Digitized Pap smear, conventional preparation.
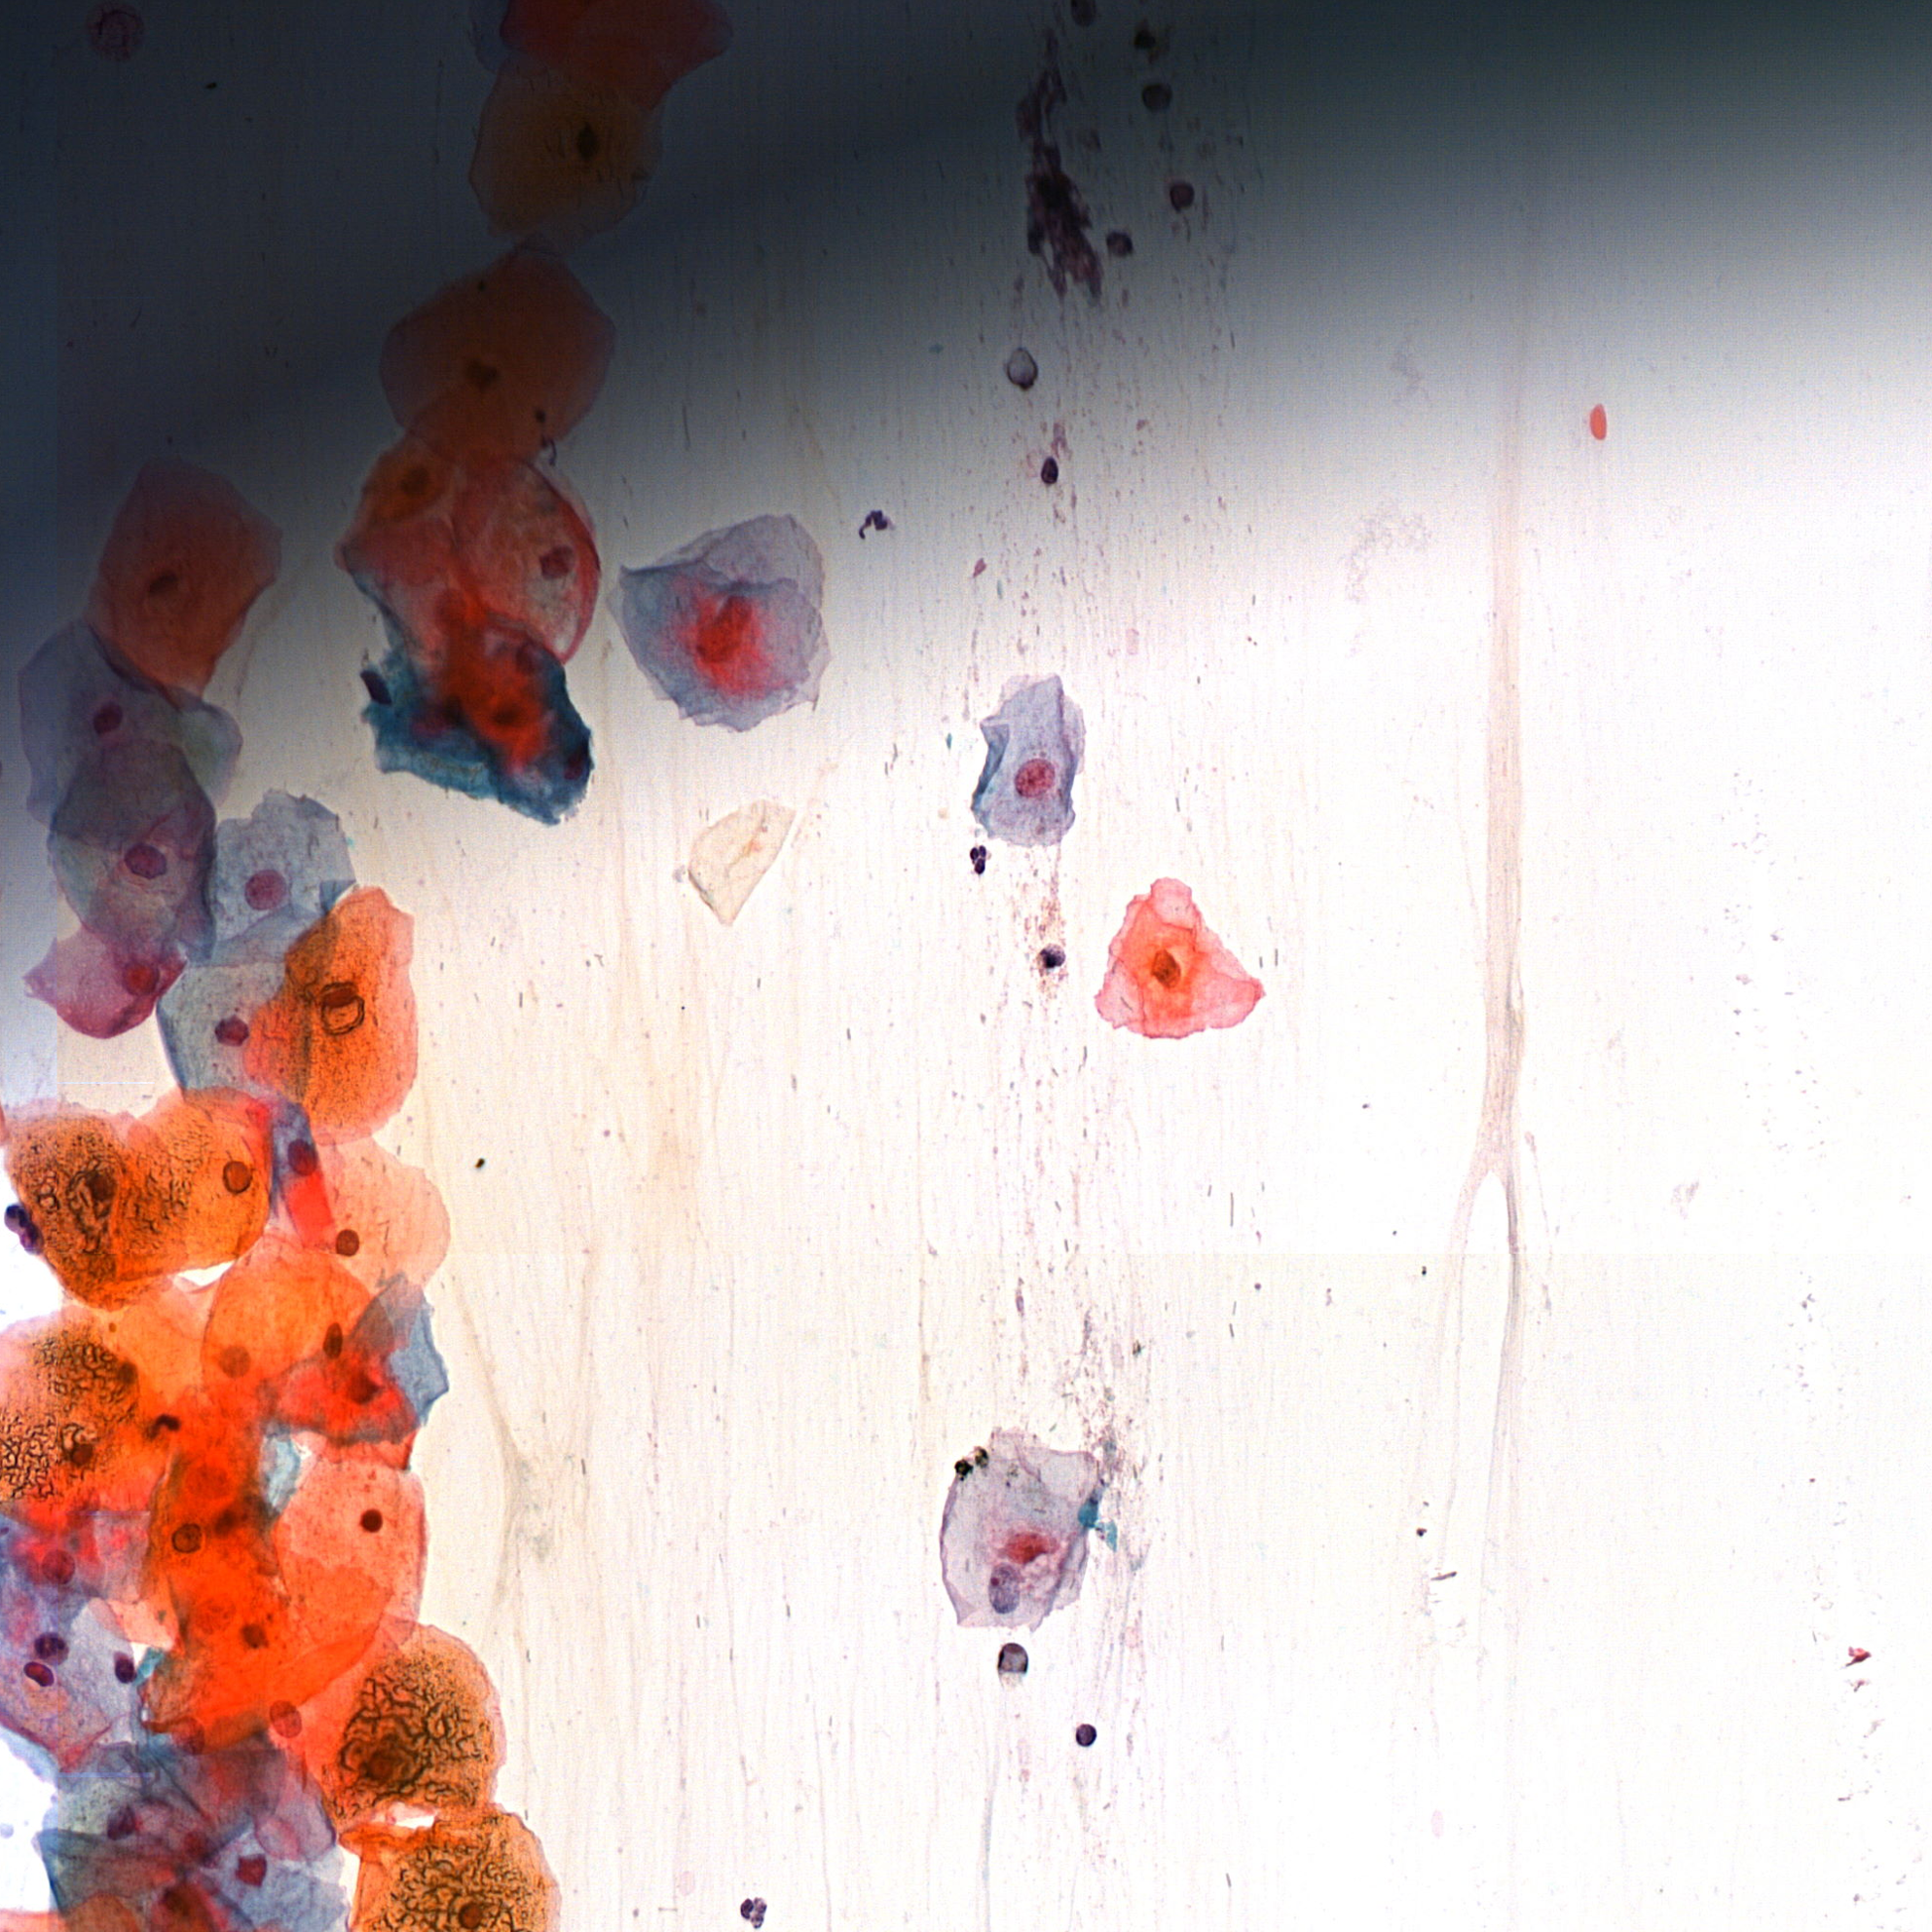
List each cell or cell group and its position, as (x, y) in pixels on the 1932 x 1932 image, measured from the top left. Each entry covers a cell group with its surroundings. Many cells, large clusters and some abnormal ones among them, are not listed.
Normal cells (NILM) at (482, 497)
Normal cells (NILM) at (225, 584)
Normal cells (NILM) at (1031, 772)
Normal cells (NILM) at (1173, 968)
Normal cells (NILM) at (1011, 1530)
Normal cells (NILM) at (83, 1868)